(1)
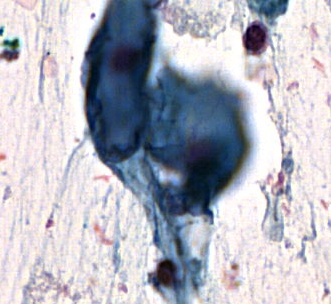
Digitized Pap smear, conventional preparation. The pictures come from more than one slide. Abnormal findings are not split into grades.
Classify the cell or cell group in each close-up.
Interpretation: not suitable for evaluation.
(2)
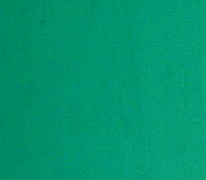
Interpretation: not suitable for evaluation.
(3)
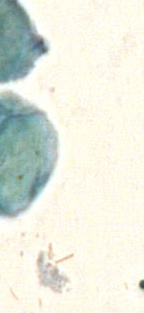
Seen here: not suitable for evaluation.
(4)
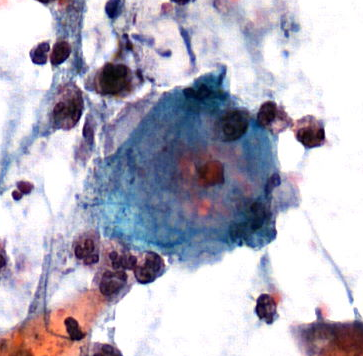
Read as no epithelial abnormality (NILM).
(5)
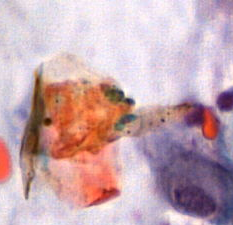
No epithelial abnormality (NILM).